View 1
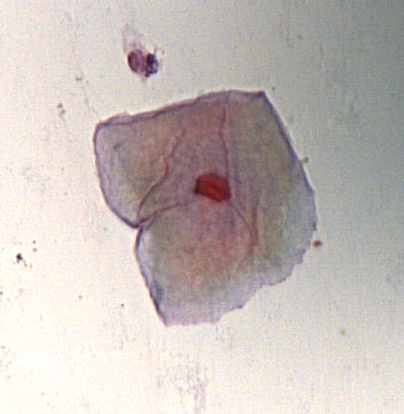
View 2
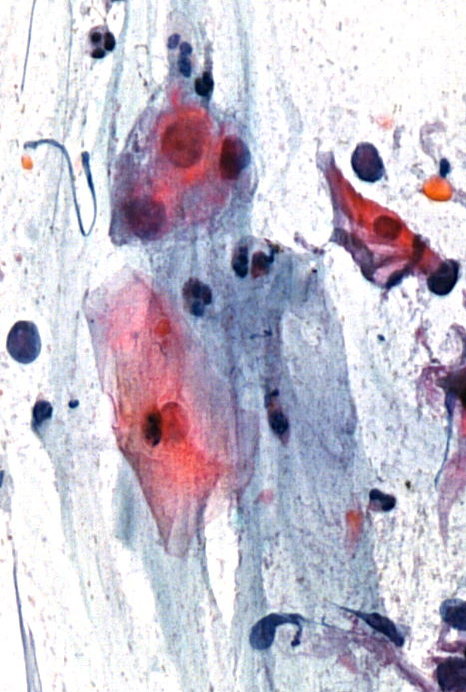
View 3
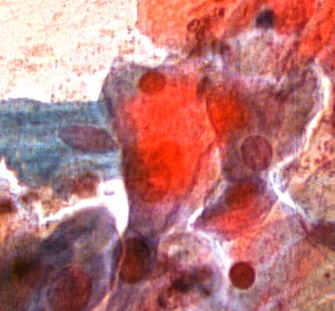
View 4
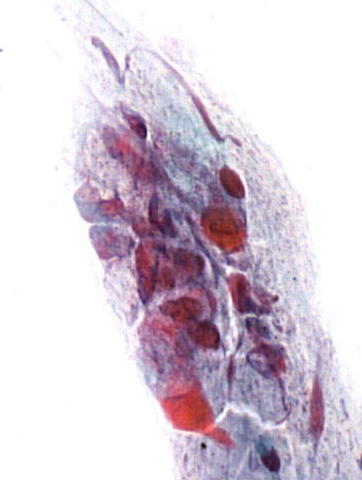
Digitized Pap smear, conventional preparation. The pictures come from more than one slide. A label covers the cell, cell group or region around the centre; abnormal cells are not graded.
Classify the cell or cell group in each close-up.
View 1: normal, NILM
View 2: normal, NILM
View 3: abnormal cells (epithelial cell abnormality)
View 4: normal, NILM